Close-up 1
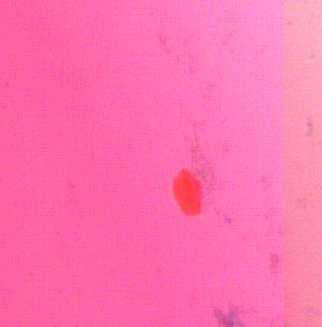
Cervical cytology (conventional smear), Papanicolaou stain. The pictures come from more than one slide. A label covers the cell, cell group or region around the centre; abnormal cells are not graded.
Interpretation: not interpretable.
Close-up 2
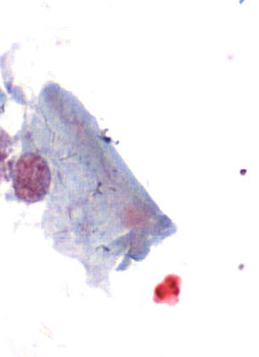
Read as not interpretable.
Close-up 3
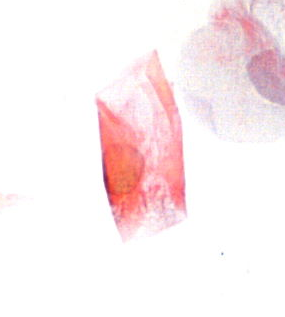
Abnormal epithelial cells.
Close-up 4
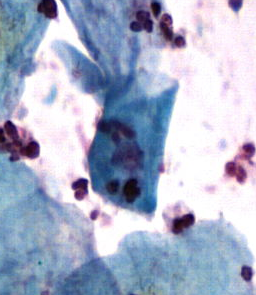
Interpretation: no epithelial abnormality (NILM).
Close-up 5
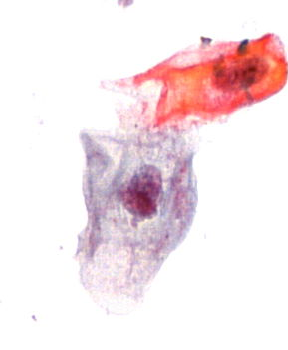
Read as abnormal epithelial cells.